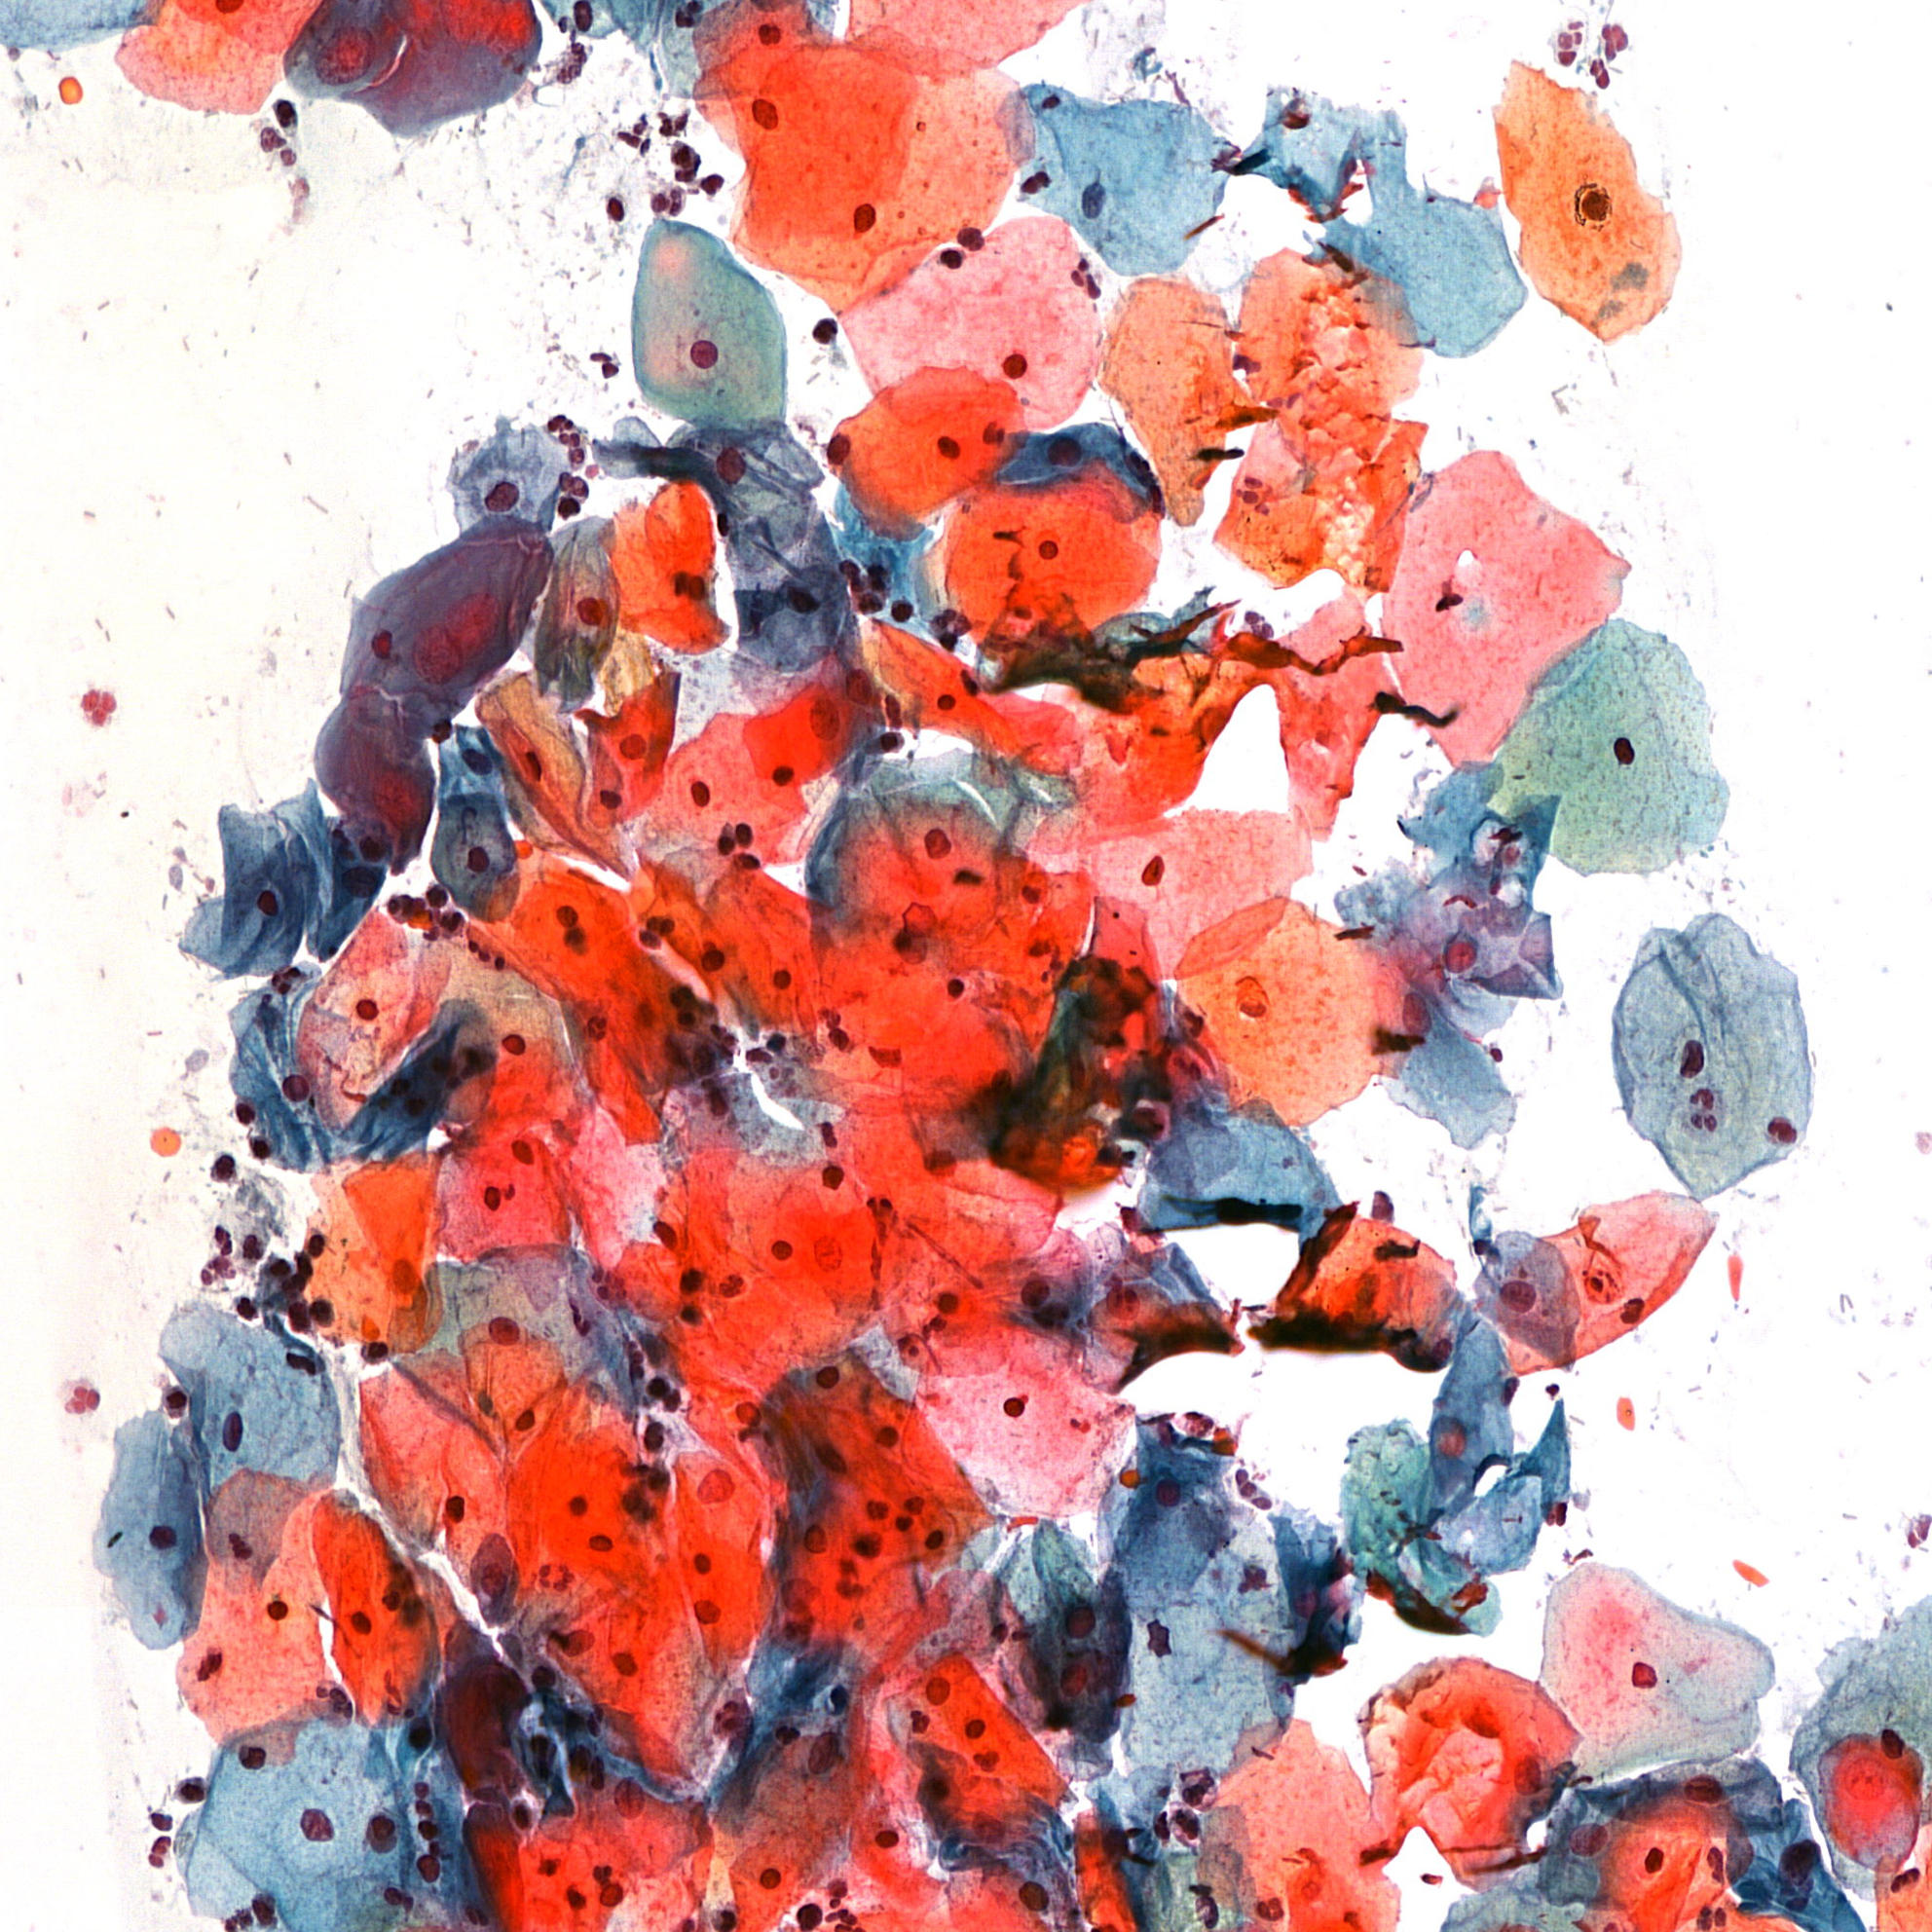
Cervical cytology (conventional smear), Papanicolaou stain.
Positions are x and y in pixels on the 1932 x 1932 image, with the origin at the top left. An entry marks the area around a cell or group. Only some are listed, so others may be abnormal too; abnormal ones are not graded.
1. Epithelial cell abnormality: x=350, y=48
2. Normal cells (NILM): x=1109, y=181
3. Normal cells (NILM): x=1068, y=464
4. Normal cells (NILM): x=275, y=888
5. Normal cells (NILM): x=1715, y=1053
6. Normal cells (NILM): x=300, y=1081
7. Not interpretable: x=1239, y=1156
8. Normal cells (NILM): x=1538, y=1299
9. Normal cells (NILM): x=223, y=1474
10. Normal cells (NILM): x=1456, y=1496
11. Normal cells (NILM): x=313, y=1760
12. Normal cells (NILM): x=1536, y=1889